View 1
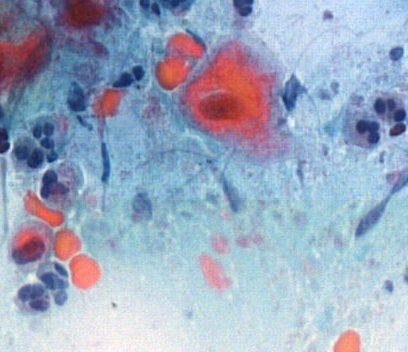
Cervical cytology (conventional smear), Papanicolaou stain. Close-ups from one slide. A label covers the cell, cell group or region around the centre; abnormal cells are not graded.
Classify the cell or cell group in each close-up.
Seen here: negative for intraepithelial lesion or malignancy (NILM).
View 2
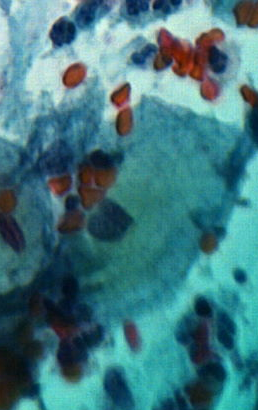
Interpretation: abnormal cells (epithelial cell abnormality).
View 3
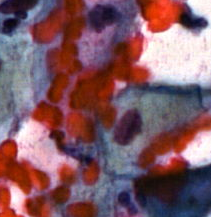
Classified as abnormal cells (epithelial cell abnormality).
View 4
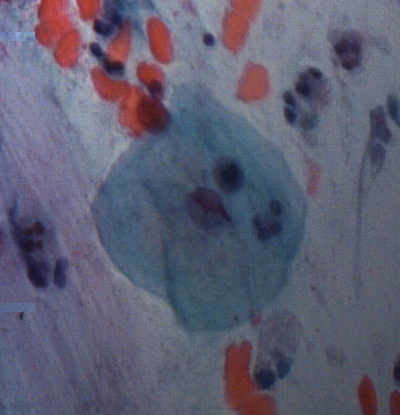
Interpretation: negative for intraepithelial lesion or malignancy (NILM).
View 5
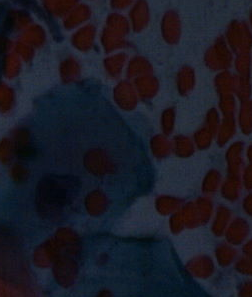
Read as abnormal cells (epithelial cell abnormality).